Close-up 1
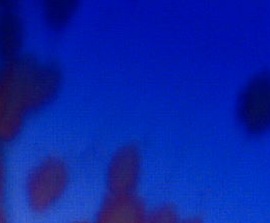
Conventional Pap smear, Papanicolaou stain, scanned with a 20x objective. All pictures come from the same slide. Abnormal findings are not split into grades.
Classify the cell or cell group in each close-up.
Classified as unsuitable for assessment.
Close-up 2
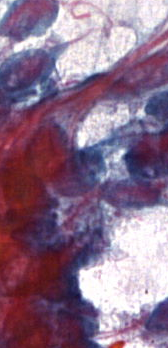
Epithelial cell abnormality.
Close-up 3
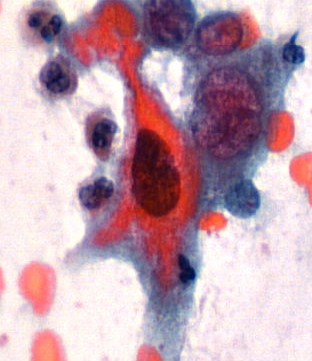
Interpretation: epithelial cell abnormality.
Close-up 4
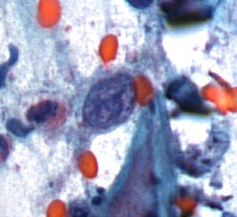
Interpretation: epithelial cell abnormality.
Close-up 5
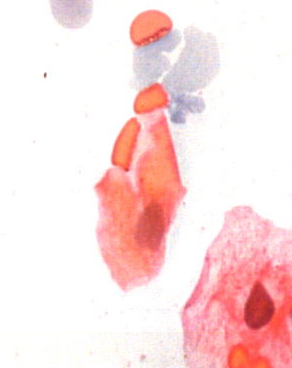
Seen here: epithelial cell abnormality.
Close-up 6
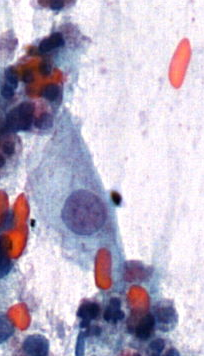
Interpretation: epithelial cell abnormality.